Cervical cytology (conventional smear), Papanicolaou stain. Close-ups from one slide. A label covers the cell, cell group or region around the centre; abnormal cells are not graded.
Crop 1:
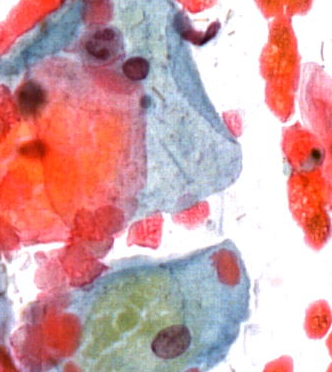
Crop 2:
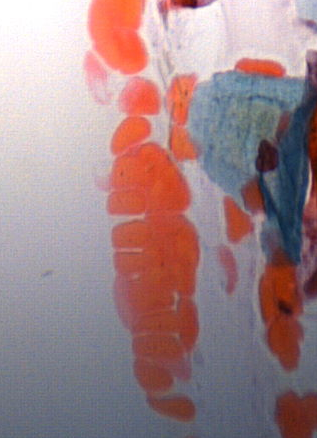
Crop 1: negative for intraepithelial lesion or malignancy (NILM)
Crop 2: negative for intraepithelial lesion or malignancy (NILM)